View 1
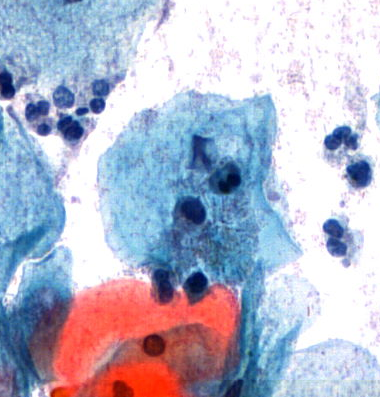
Digitized Pap smear, conventional preparation.
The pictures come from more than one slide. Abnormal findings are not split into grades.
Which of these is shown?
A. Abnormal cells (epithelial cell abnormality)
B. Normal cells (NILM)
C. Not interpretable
B. Normal cells (NILM)
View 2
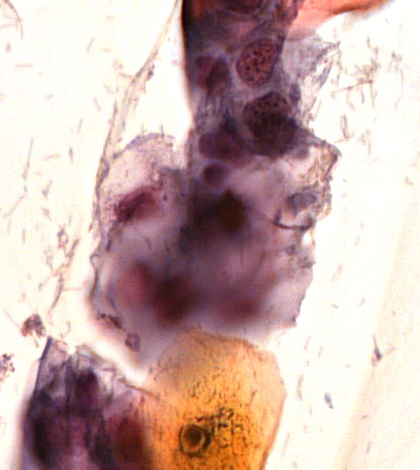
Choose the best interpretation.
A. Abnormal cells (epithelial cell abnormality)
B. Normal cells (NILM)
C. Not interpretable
A. Abnormal cells (epithelial cell abnormality)